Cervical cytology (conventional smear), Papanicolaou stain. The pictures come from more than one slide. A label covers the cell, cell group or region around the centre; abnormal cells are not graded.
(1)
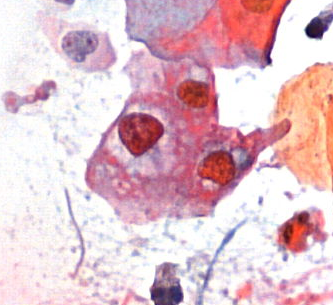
Screening result: abnormal epithelial cells
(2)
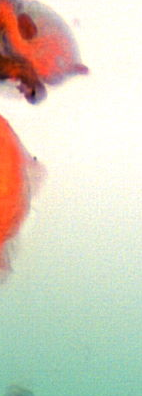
Screening result: not interpretable
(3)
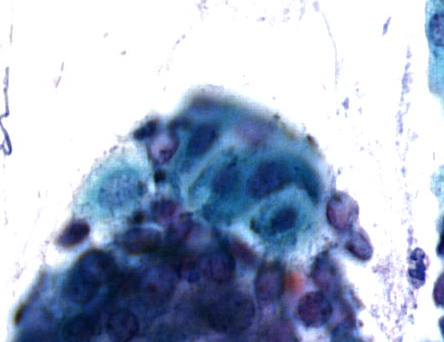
Screening result: abnormal epithelial cells
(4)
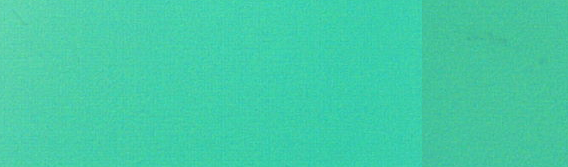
Screening result: not interpretable
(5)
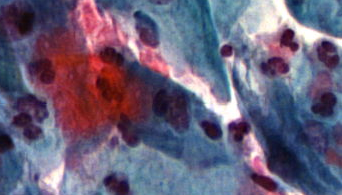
Screening result: negative for intraepithelial lesion or malignancy (NILM)